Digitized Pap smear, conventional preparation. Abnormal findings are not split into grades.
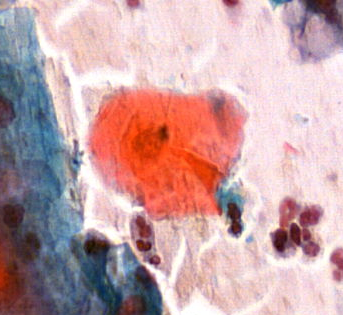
{"screening_result": "normal cells (NILM)"}